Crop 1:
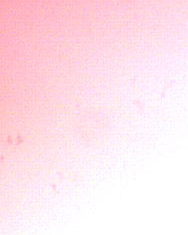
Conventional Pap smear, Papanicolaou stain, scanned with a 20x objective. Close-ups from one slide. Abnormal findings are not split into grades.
Seen here: not interpretable.
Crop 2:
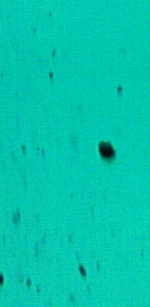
Read as not interpretable.
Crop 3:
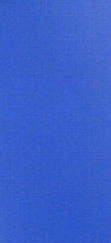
Read as not interpretable.
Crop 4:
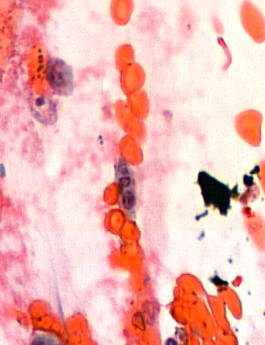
Seen here: not interpretable.
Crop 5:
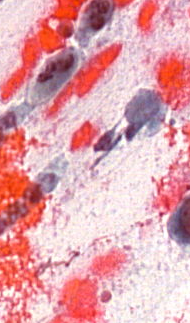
Interpretation: not interpretable.
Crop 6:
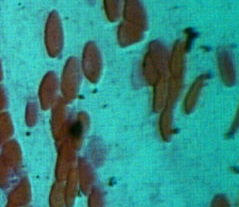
Not interpretable.